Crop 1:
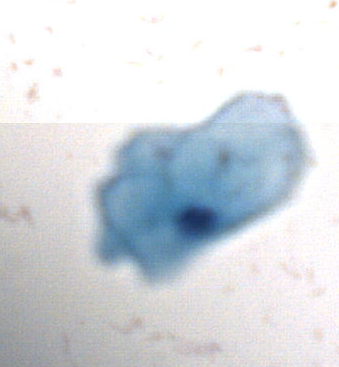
Papanicolaou-stained cervical smear.
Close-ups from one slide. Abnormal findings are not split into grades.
Not suitable for evaluation.
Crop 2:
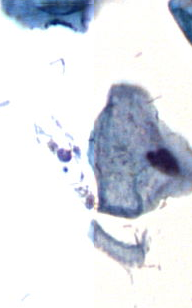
Seen here: not suitable for evaluation.
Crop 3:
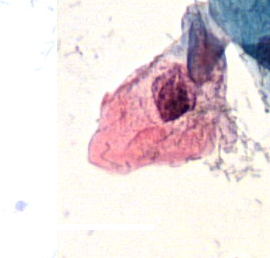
Seen here: not suitable for evaluation.
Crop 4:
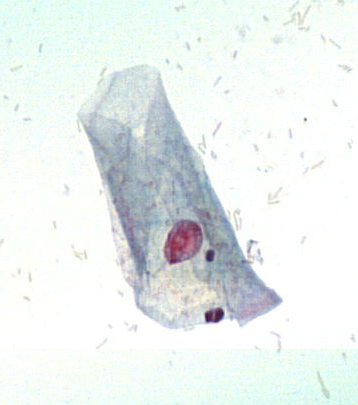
Interpretation: negative for intraepithelial lesion or malignancy (NILM).
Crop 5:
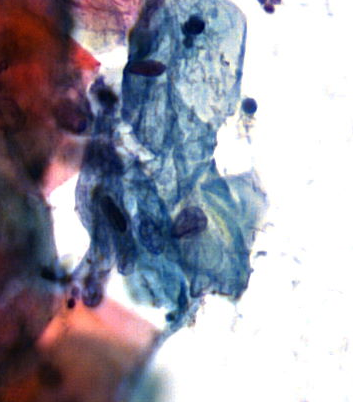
Classified as not suitable for evaluation.
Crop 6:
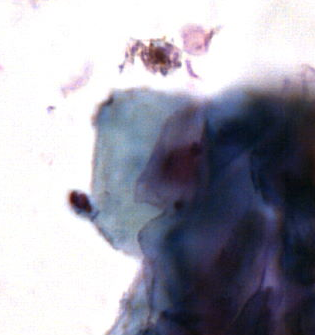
Not suitable for evaluation.
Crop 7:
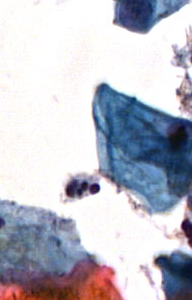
Not suitable for evaluation.
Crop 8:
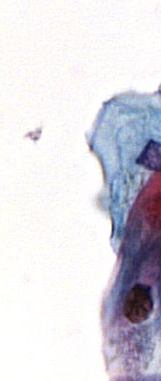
Not suitable for evaluation.